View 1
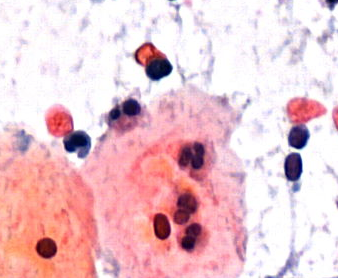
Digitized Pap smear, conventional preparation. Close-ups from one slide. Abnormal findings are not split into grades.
No epithelial abnormality (NILM).
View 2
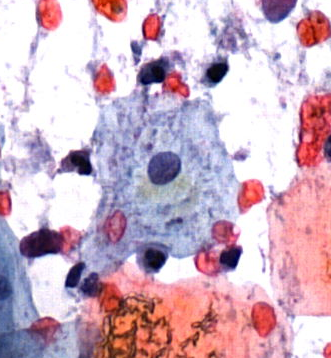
Interpretation: no epithelial abnormality (NILM).
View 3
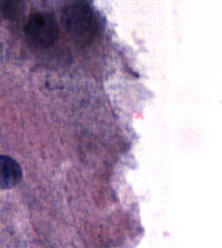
Classified as unsuitable for assessment.
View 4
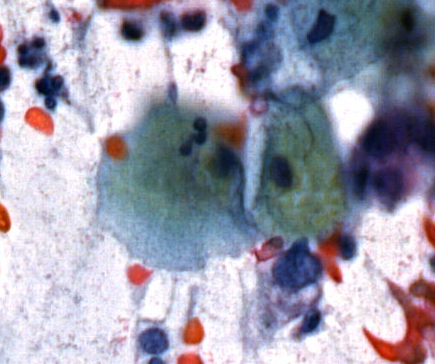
Classified as no epithelial abnormality (NILM).
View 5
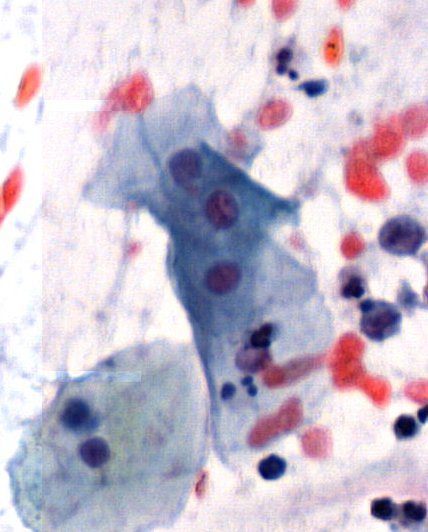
Interpretation: no epithelial abnormality (NILM).
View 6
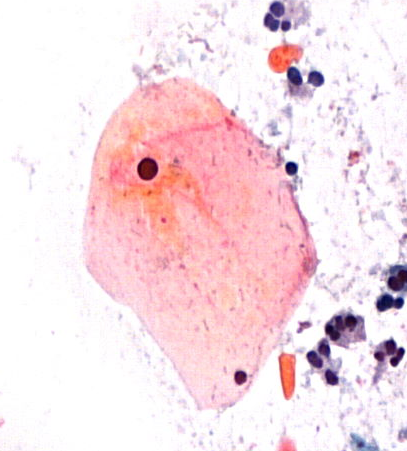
Read as no epithelial abnormality (NILM).
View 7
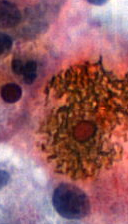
Interpretation: unsuitable for assessment.
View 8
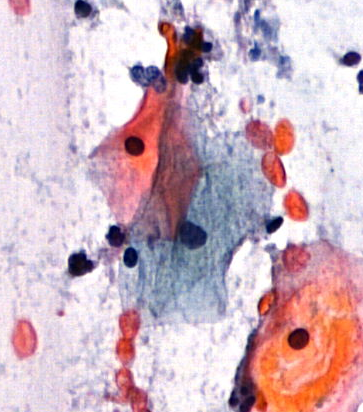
Classified as no epithelial abnormality (NILM).